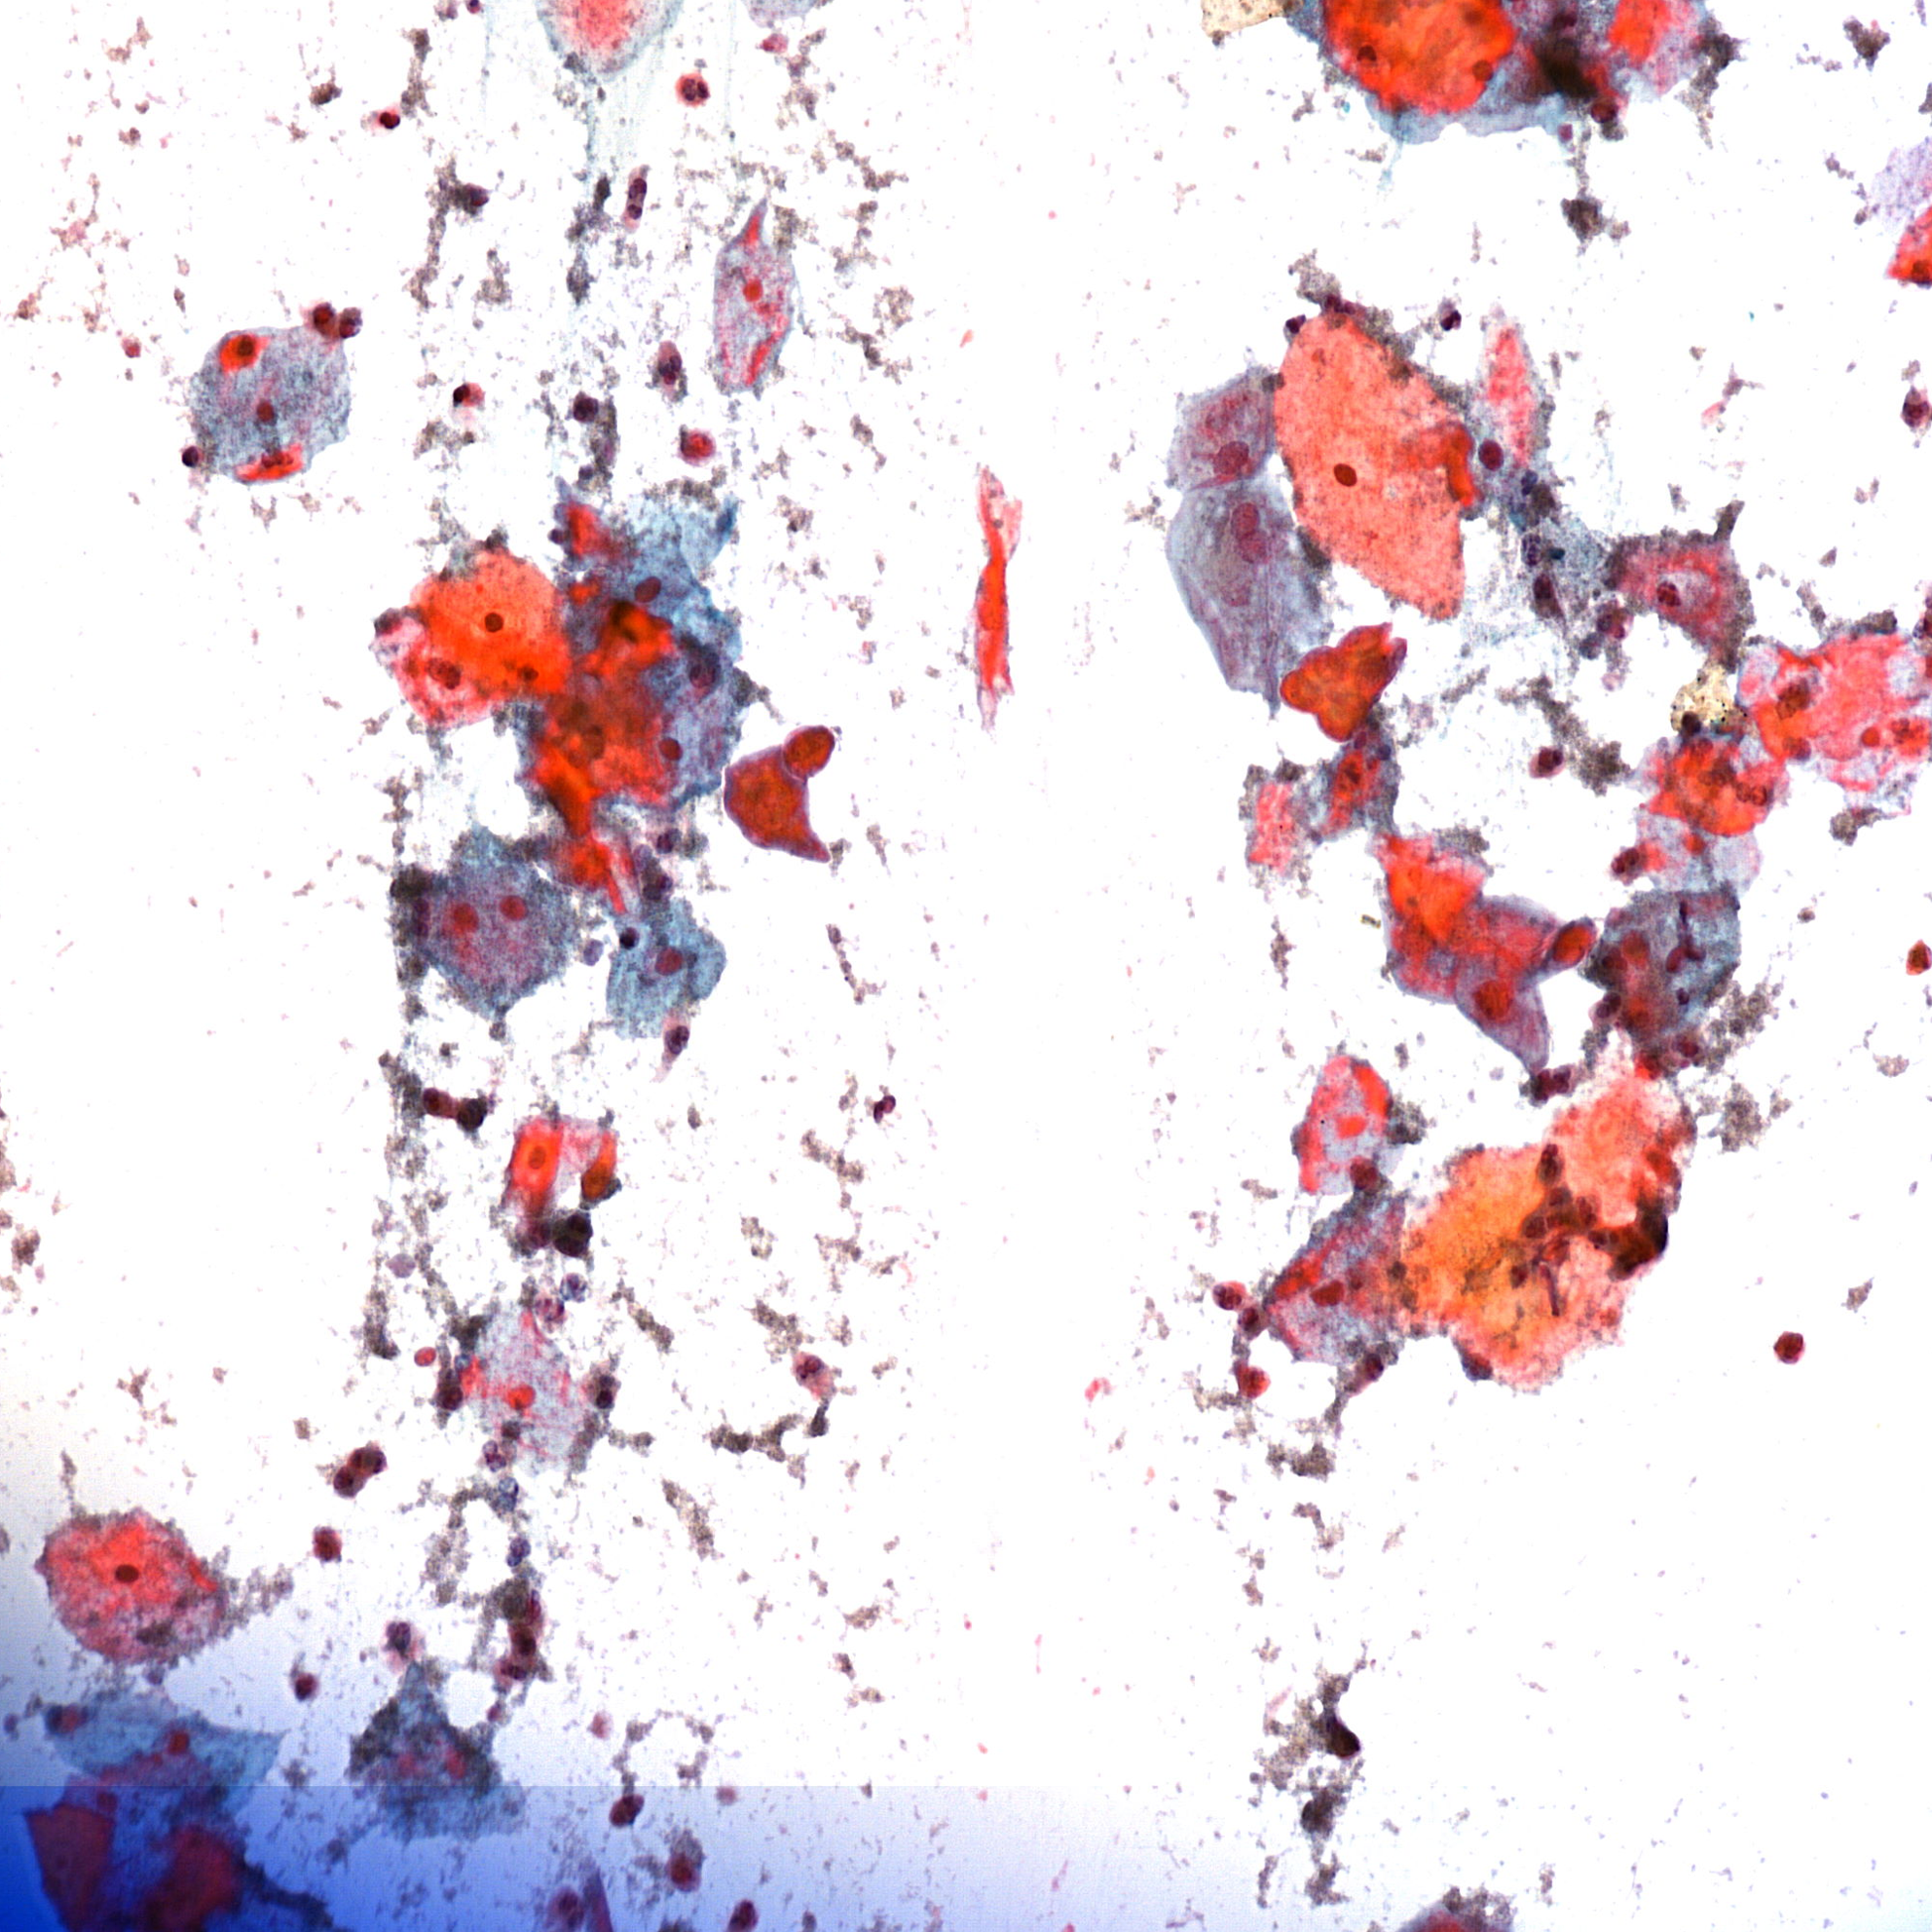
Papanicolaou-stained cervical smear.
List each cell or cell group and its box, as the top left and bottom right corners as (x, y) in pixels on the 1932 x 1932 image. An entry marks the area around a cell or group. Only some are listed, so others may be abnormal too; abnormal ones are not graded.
Not suitable for evaluation: (1452, 451), (1829, 734); (687, 736), (904, 947)